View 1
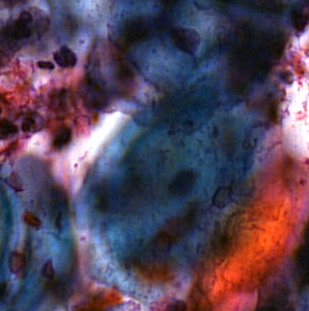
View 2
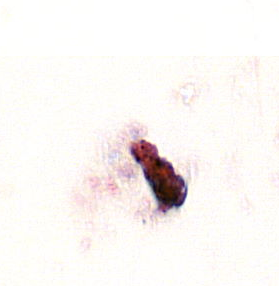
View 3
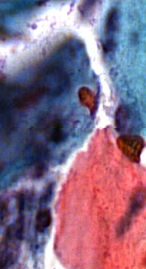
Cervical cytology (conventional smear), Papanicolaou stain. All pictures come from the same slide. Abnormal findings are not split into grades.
View 1: unsuitable for assessment
View 2: unsuitable for assessment
View 3: unsuitable for assessment